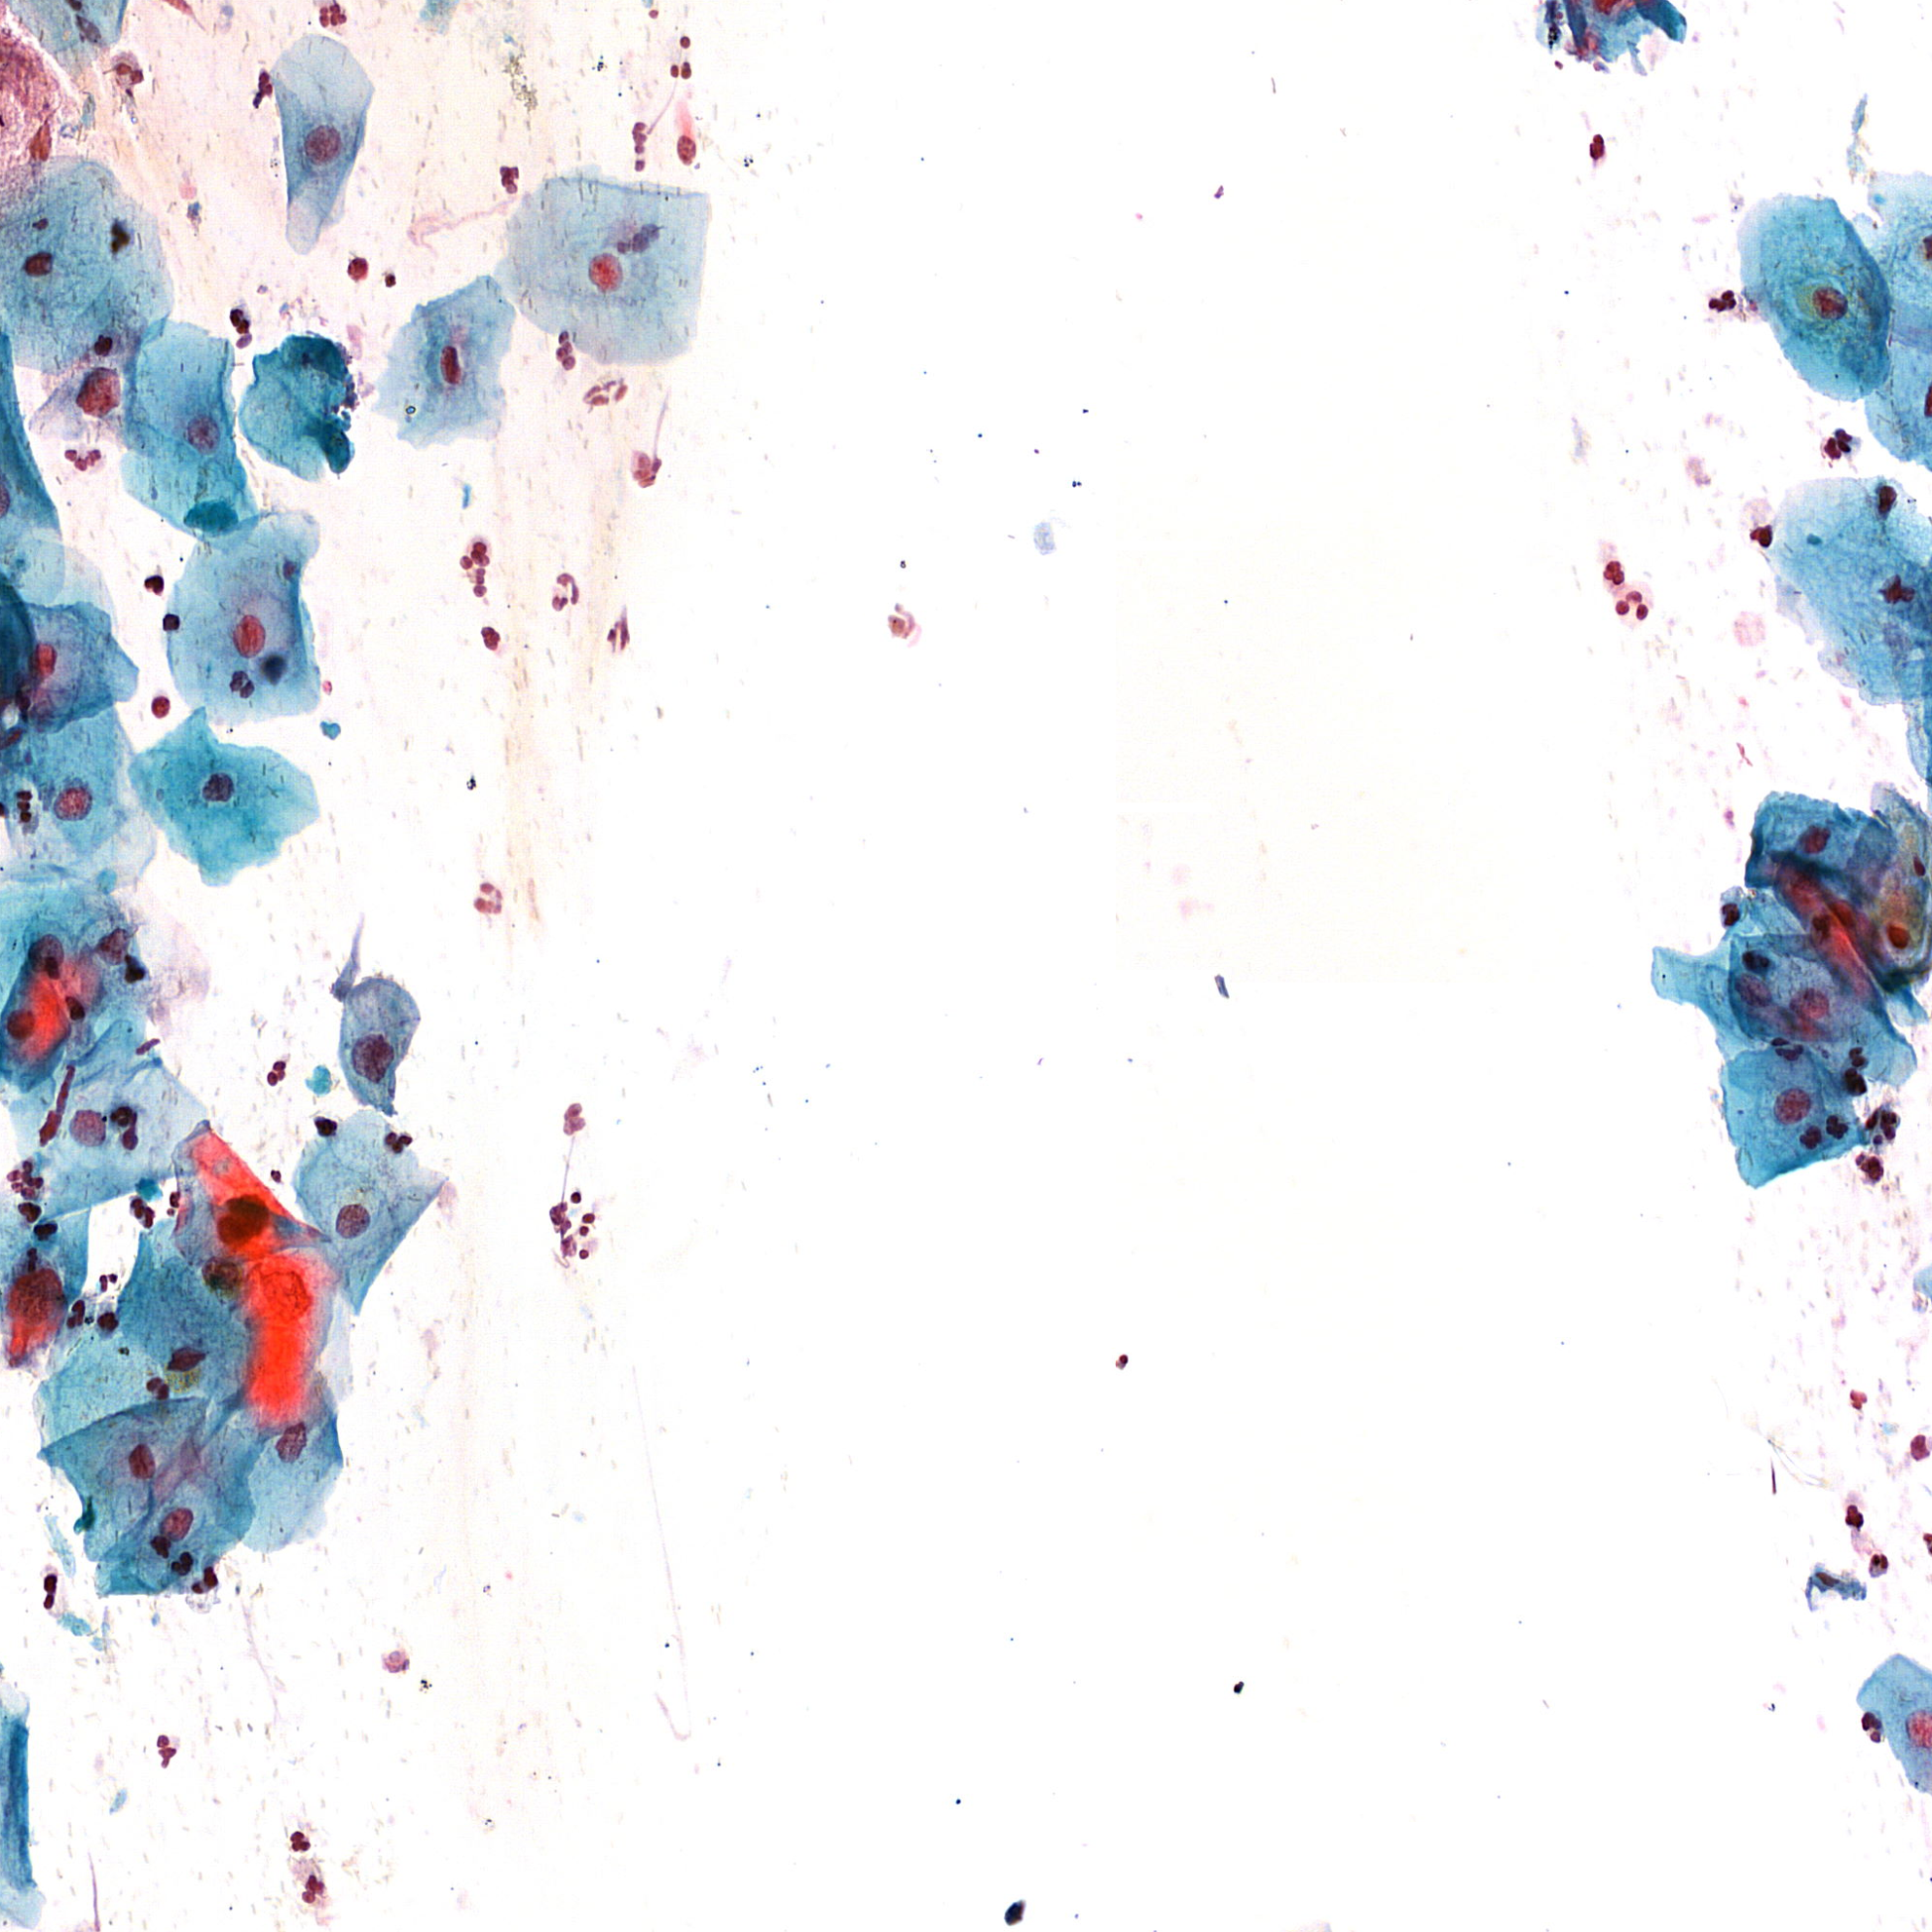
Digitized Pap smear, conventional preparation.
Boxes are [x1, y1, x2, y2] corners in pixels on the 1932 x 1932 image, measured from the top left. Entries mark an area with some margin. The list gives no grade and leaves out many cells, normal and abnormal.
Abnormal cells (epithelial cell abnormality): [0, 87, 230, 457]; [0, 264, 129, 624]
Normal, NILM: [1650, 102, 1932, 566]